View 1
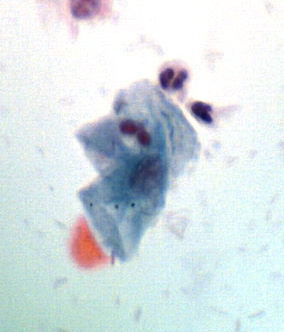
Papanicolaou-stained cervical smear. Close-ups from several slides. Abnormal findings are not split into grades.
Negative for intraepithelial lesion or malignancy (NILM).
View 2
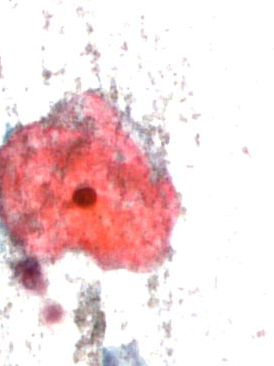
Negative for intraepithelial lesion or malignancy (NILM).
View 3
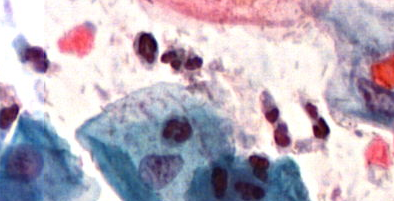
Negative for intraepithelial lesion or malignancy (NILM).
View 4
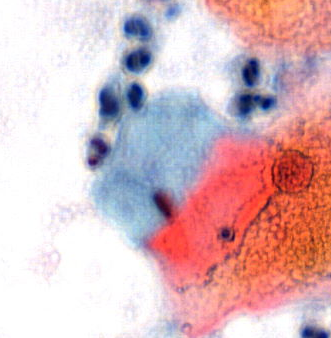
Read as unsuitable for assessment.